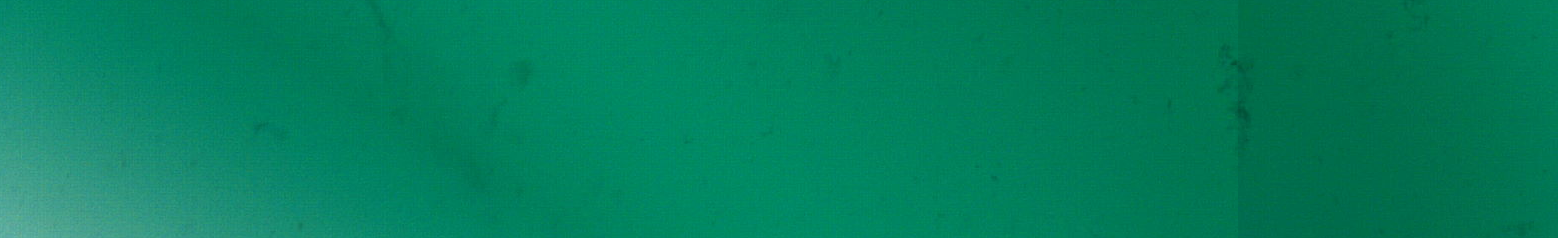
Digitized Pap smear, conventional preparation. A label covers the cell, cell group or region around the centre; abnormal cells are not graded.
Classified as unsuitable for assessment.